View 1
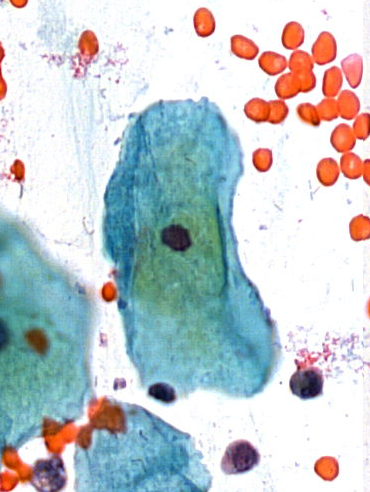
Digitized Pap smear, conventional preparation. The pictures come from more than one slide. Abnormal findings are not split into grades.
Interpretation: normal, NILM.
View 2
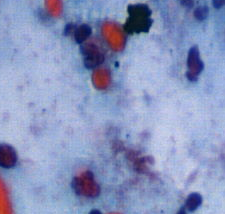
Read as not interpretable.
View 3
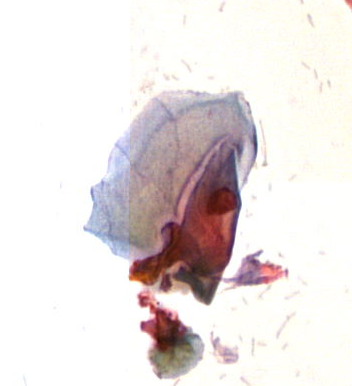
Not interpretable.
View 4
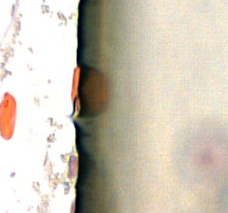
Not interpretable.
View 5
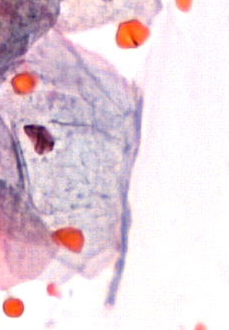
Seen here: not interpretable.